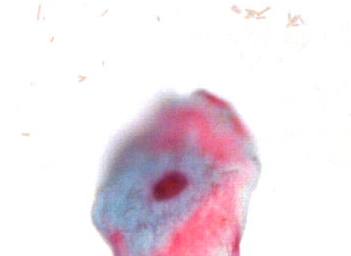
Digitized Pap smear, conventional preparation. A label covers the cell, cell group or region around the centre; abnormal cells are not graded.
Read as not interpretable.